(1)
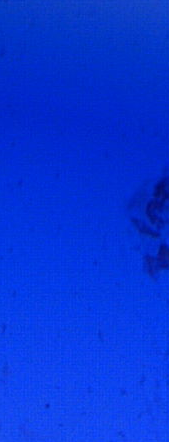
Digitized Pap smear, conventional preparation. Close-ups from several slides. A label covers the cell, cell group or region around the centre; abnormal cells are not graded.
Screening result: not suitable for evaluation
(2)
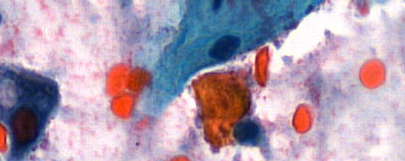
Screening result: no epithelial abnormality (NILM)
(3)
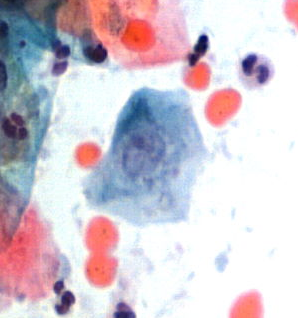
Screening result: no epithelial abnormality (NILM)
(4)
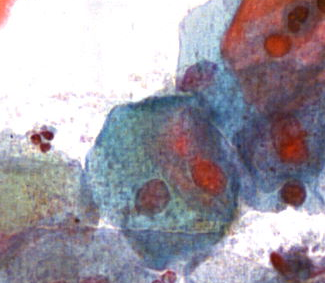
Screening result: no epithelial abnormality (NILM)